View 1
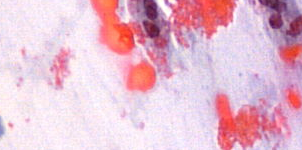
Cervical cytology (conventional smear), Papanicolaou stain.
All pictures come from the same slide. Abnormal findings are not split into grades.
{"screening_result": "not interpretable"}
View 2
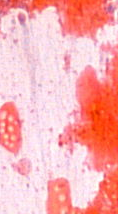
{"screening_result": "not interpretable"}